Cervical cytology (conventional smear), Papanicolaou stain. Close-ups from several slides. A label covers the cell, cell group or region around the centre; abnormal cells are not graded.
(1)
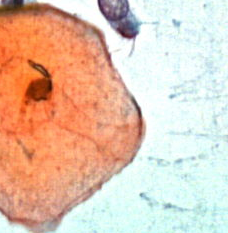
Interpretation: normal, NILM.
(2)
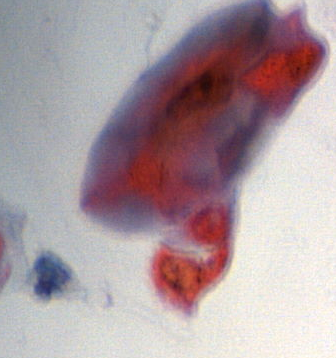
Interpretation: not interpretable.
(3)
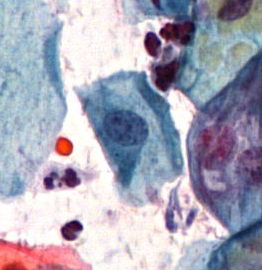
Abnormal cells (epithelial cell abnormality).
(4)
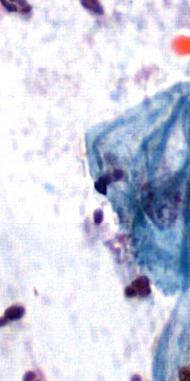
Read as abnormal cells (epithelial cell abnormality).
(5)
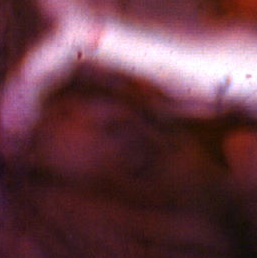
Seen here: not interpretable.